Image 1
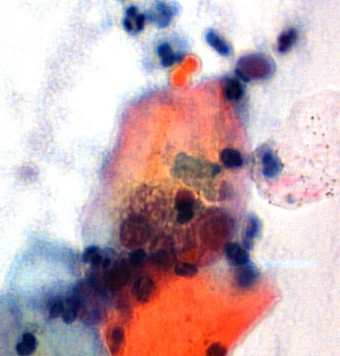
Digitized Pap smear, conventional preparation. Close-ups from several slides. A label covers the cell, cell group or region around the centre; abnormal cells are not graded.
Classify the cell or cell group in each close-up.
Classified as not suitable for evaluation.
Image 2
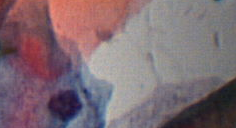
Classified as not suitable for evaluation.
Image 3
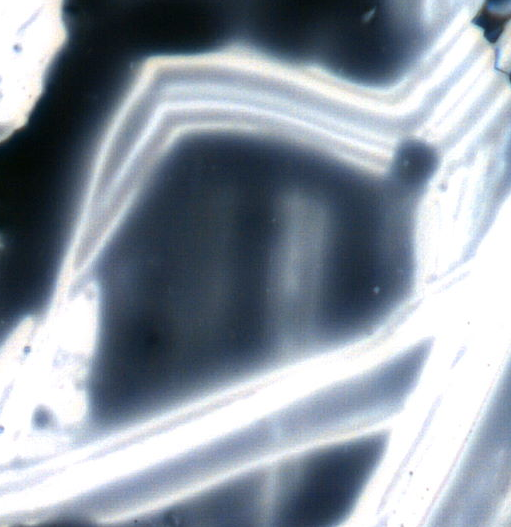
Interpretation: not suitable for evaluation.